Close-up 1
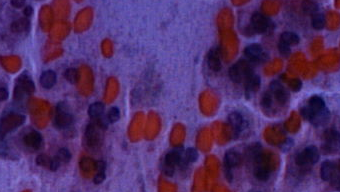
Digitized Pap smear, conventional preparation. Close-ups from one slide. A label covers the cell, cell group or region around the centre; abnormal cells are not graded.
{"screening_result": "not interpretable"}
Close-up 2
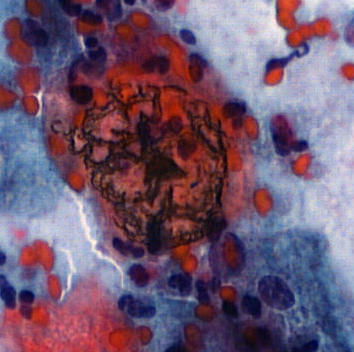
{"screening_result": "not interpretable"}
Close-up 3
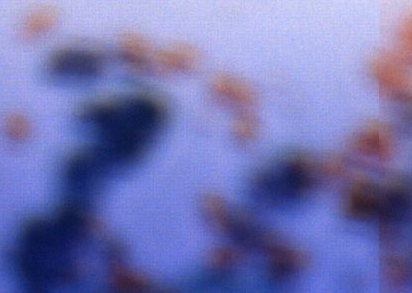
{"screening_result": "not interpretable"}